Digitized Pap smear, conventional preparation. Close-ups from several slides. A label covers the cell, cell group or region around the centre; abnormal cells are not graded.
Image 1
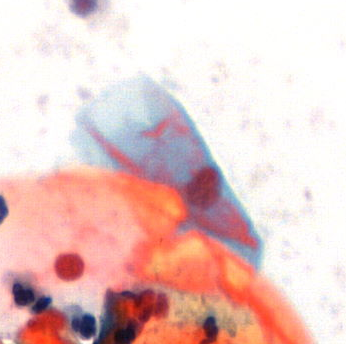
Read as no epithelial abnormality (NILM).
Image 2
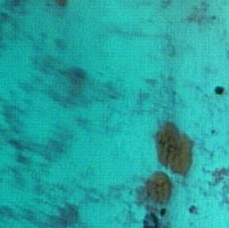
Interpretation: not suitable for evaluation.
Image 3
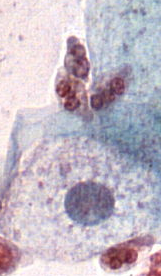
Classified as abnormal epithelial cells.
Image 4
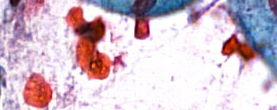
Read as not suitable for evaluation.